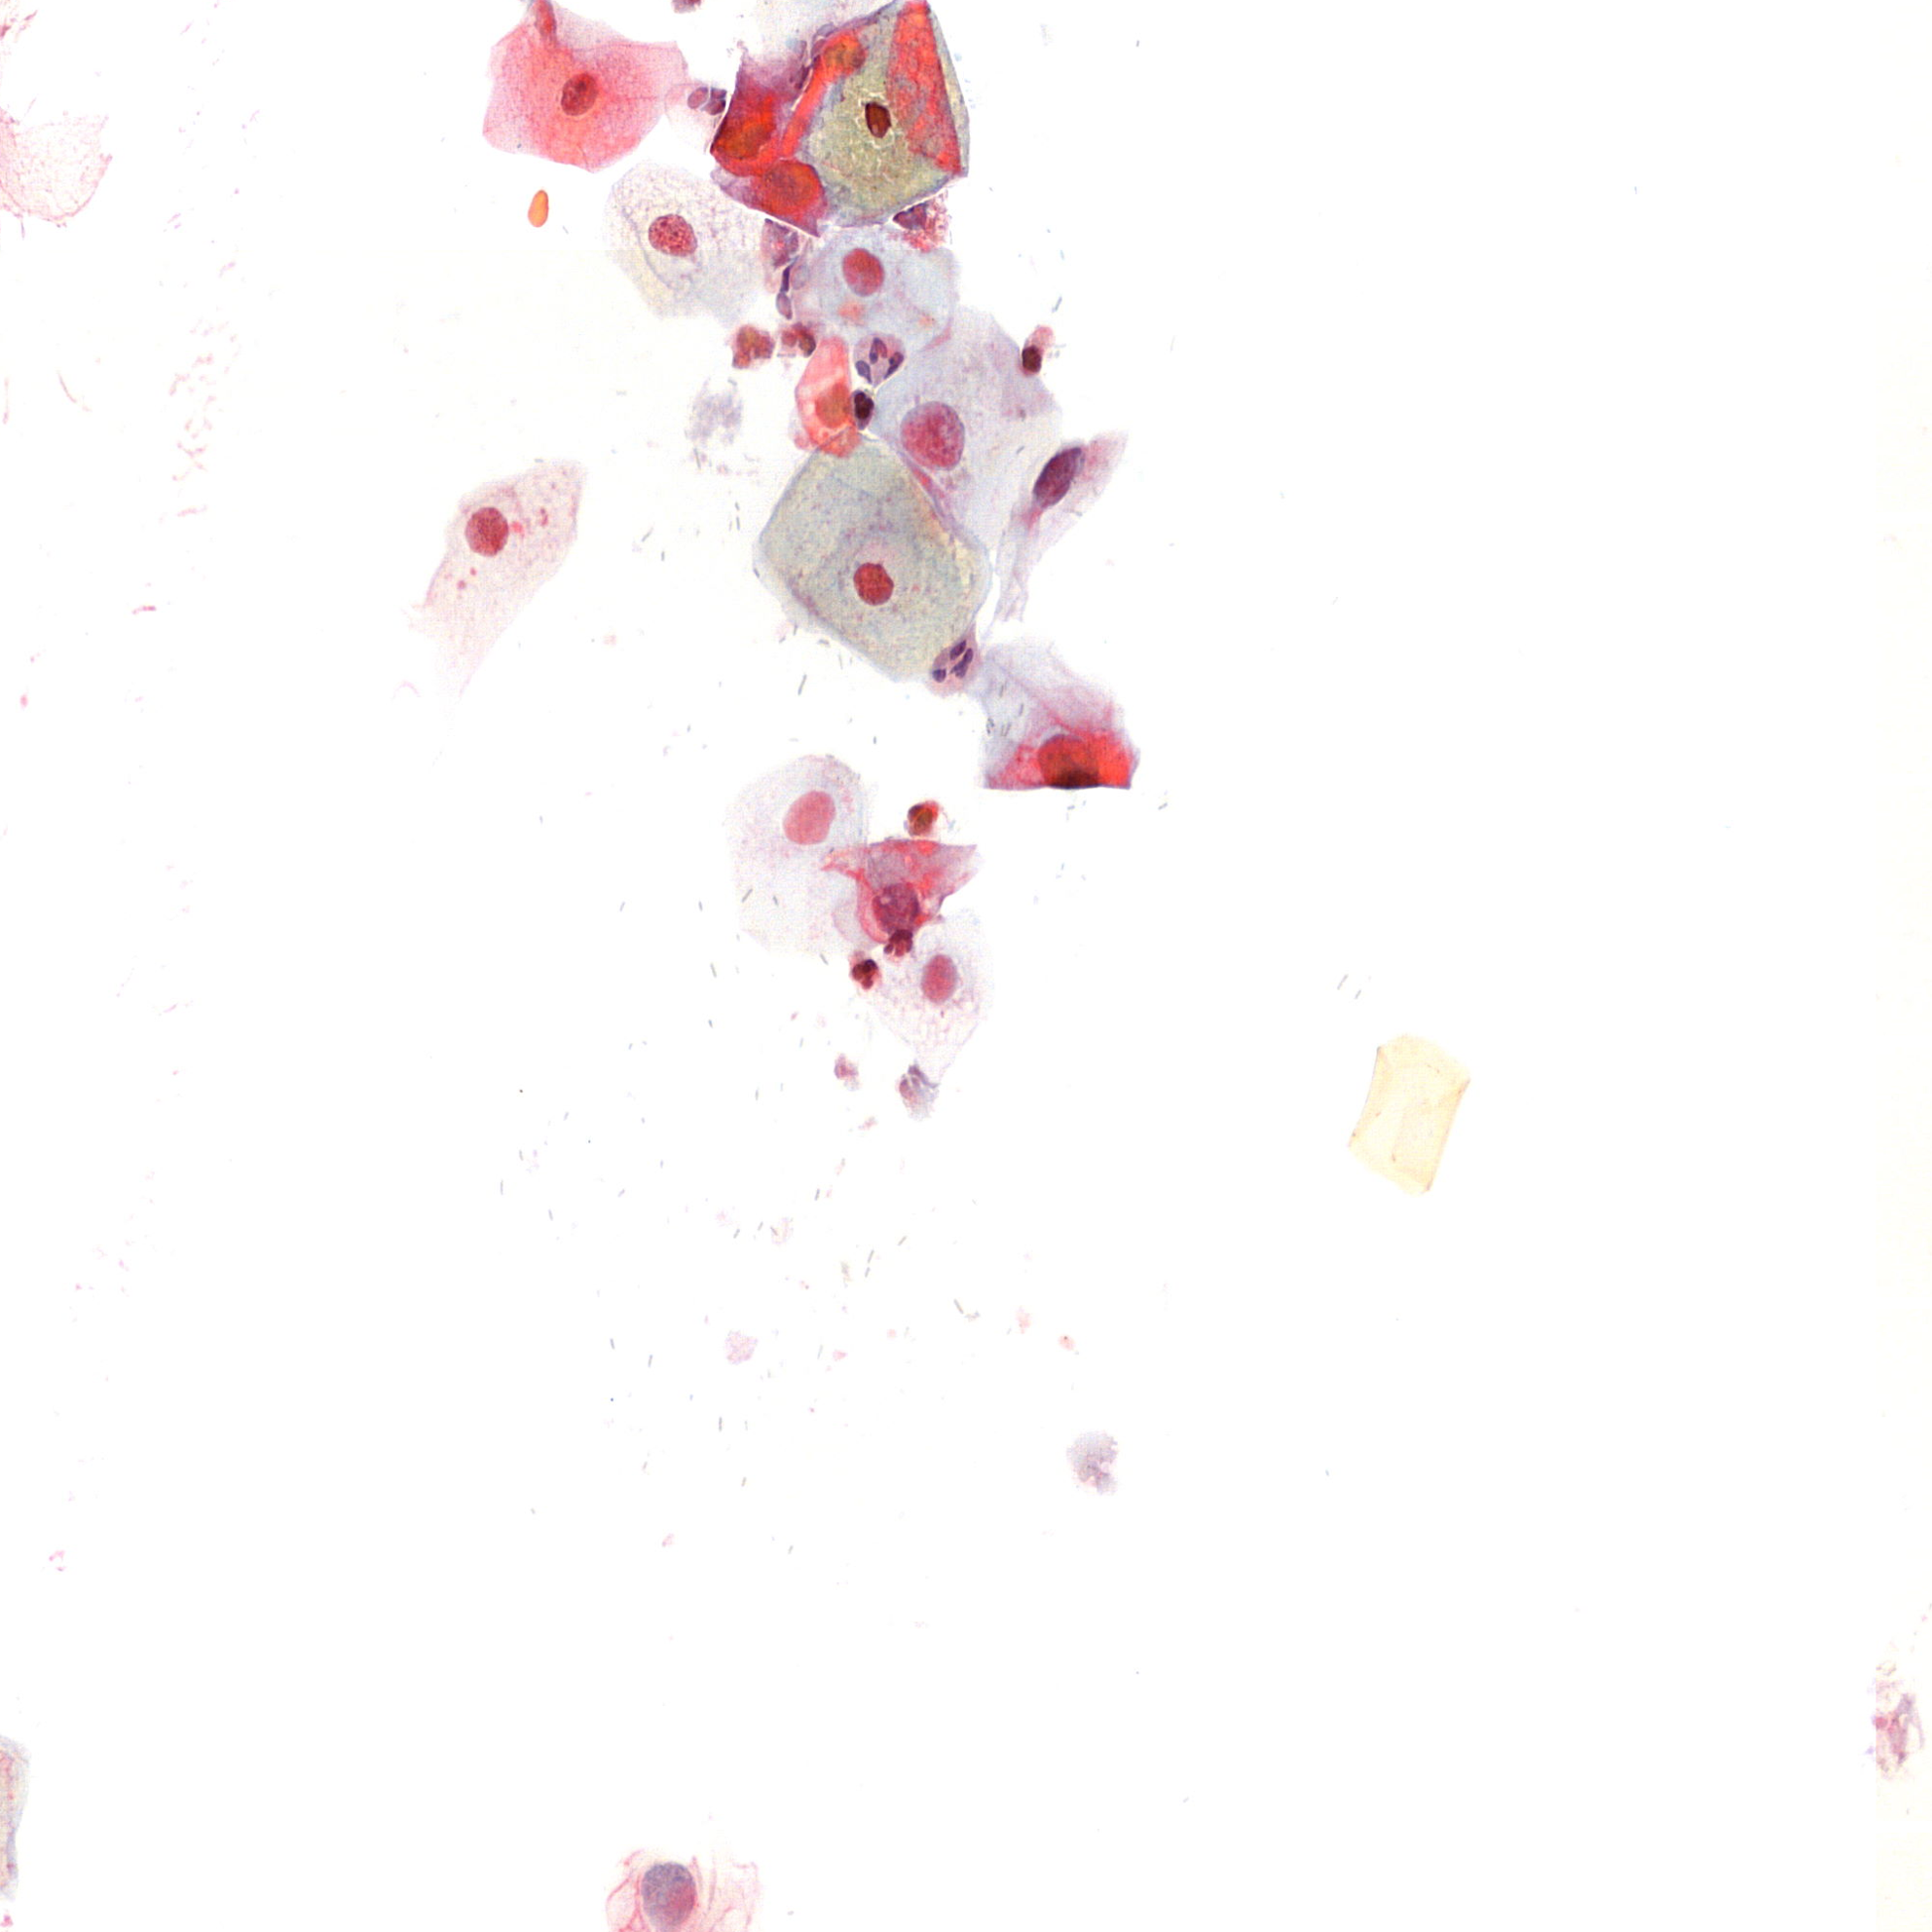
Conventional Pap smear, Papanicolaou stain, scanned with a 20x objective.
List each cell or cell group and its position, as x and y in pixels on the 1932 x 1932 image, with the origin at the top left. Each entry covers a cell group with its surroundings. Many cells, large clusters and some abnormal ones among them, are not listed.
Normal cells (NILM): x=580, y=91; x=926, y=112; x=502, y=519; x=900, y=556